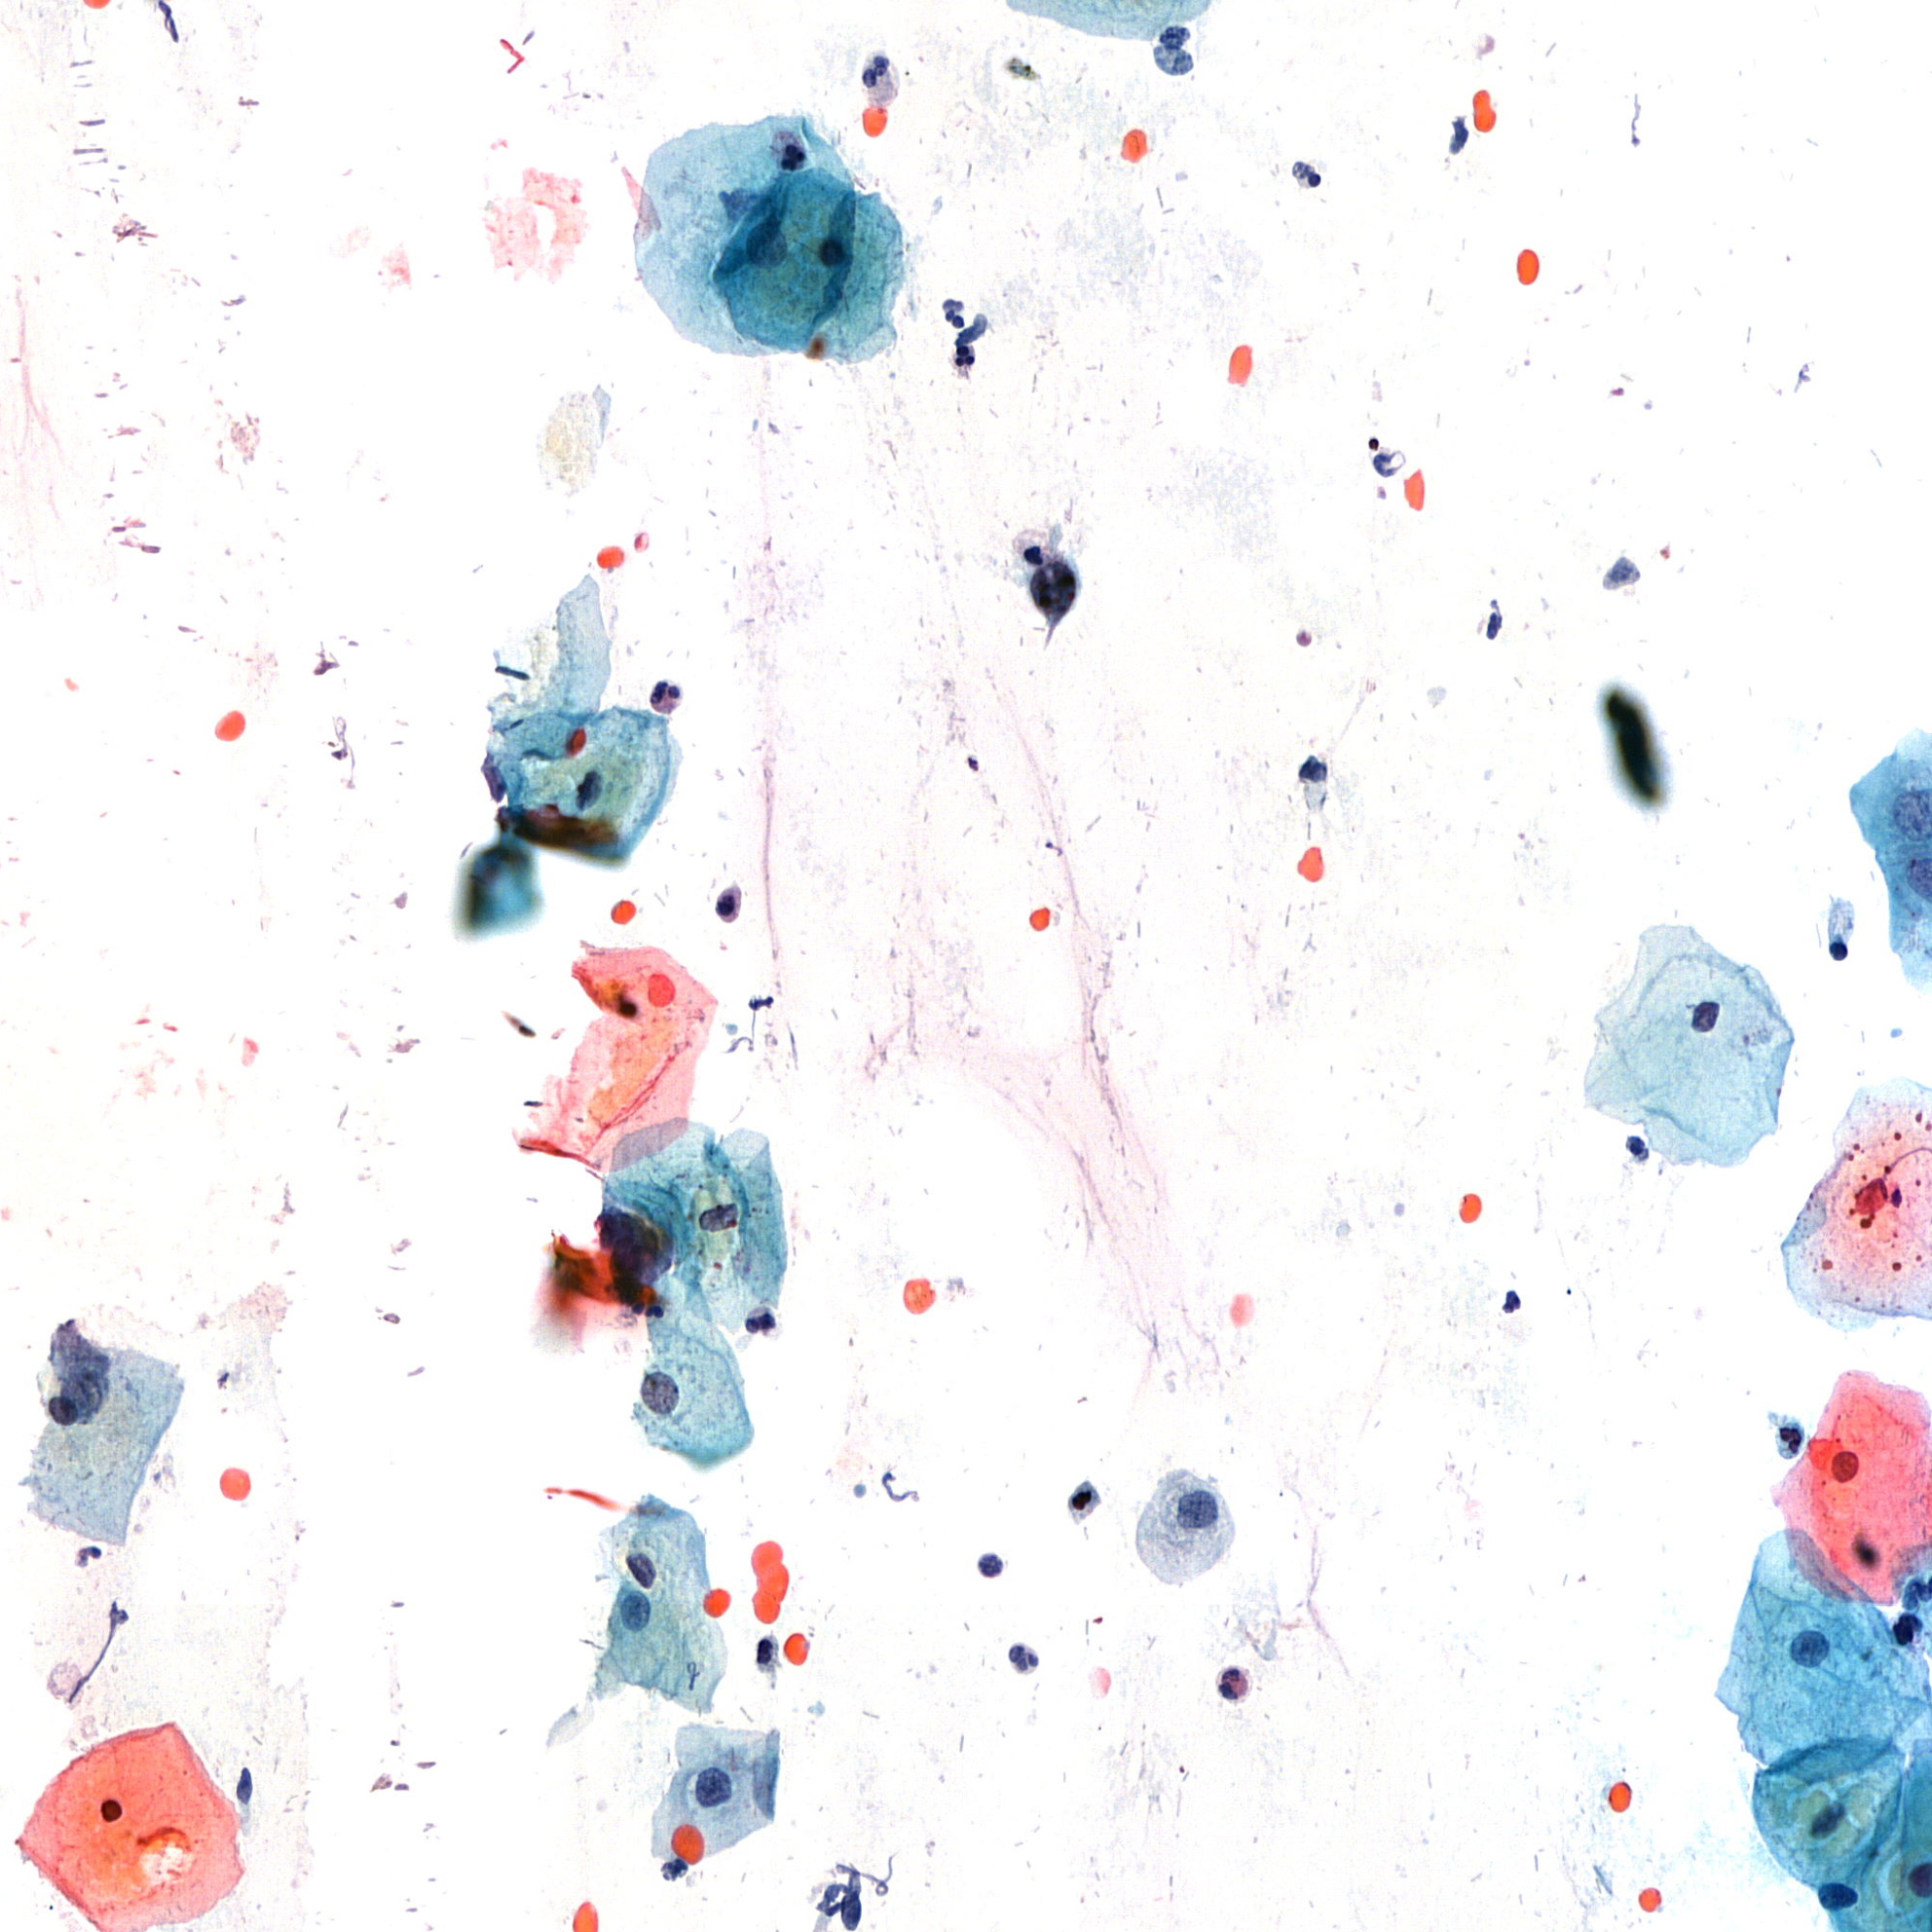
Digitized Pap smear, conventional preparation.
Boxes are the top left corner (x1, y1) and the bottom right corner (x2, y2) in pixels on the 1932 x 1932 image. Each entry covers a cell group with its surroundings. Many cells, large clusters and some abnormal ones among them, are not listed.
Epithelial cell abnormality at x1=1764, y1=646, x2=1932, y2=1056